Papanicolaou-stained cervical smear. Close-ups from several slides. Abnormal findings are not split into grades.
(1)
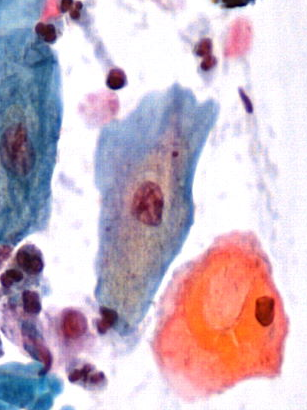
Negative for intraepithelial lesion or malignancy (NILM).
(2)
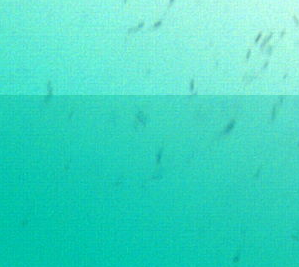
Unsuitable for assessment.